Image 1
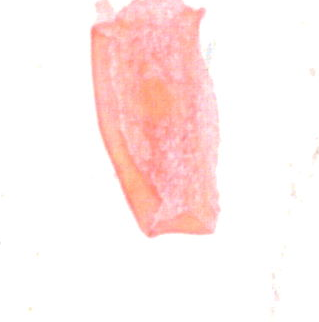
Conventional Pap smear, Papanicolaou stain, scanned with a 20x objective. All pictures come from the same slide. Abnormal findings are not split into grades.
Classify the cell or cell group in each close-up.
Seen here: unsuitable for assessment.
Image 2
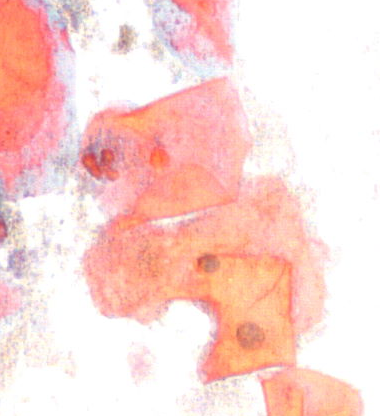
Interpretation: no epithelial abnormality (NILM).